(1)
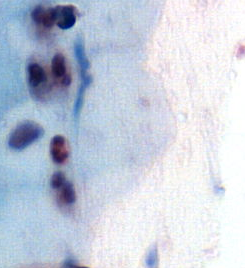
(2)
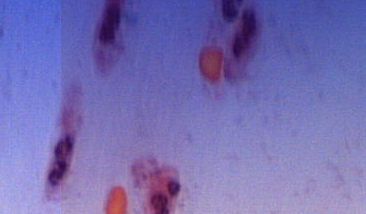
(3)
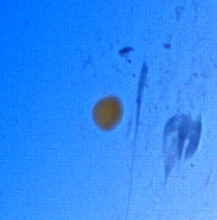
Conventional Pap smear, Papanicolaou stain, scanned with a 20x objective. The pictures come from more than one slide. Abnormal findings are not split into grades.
Image 1: not suitable for evaluation
Image 2: not suitable for evaluation
Image 3: not suitable for evaluation